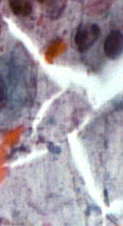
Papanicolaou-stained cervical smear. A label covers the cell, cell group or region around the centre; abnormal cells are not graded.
Screening result: not suitable for evaluation